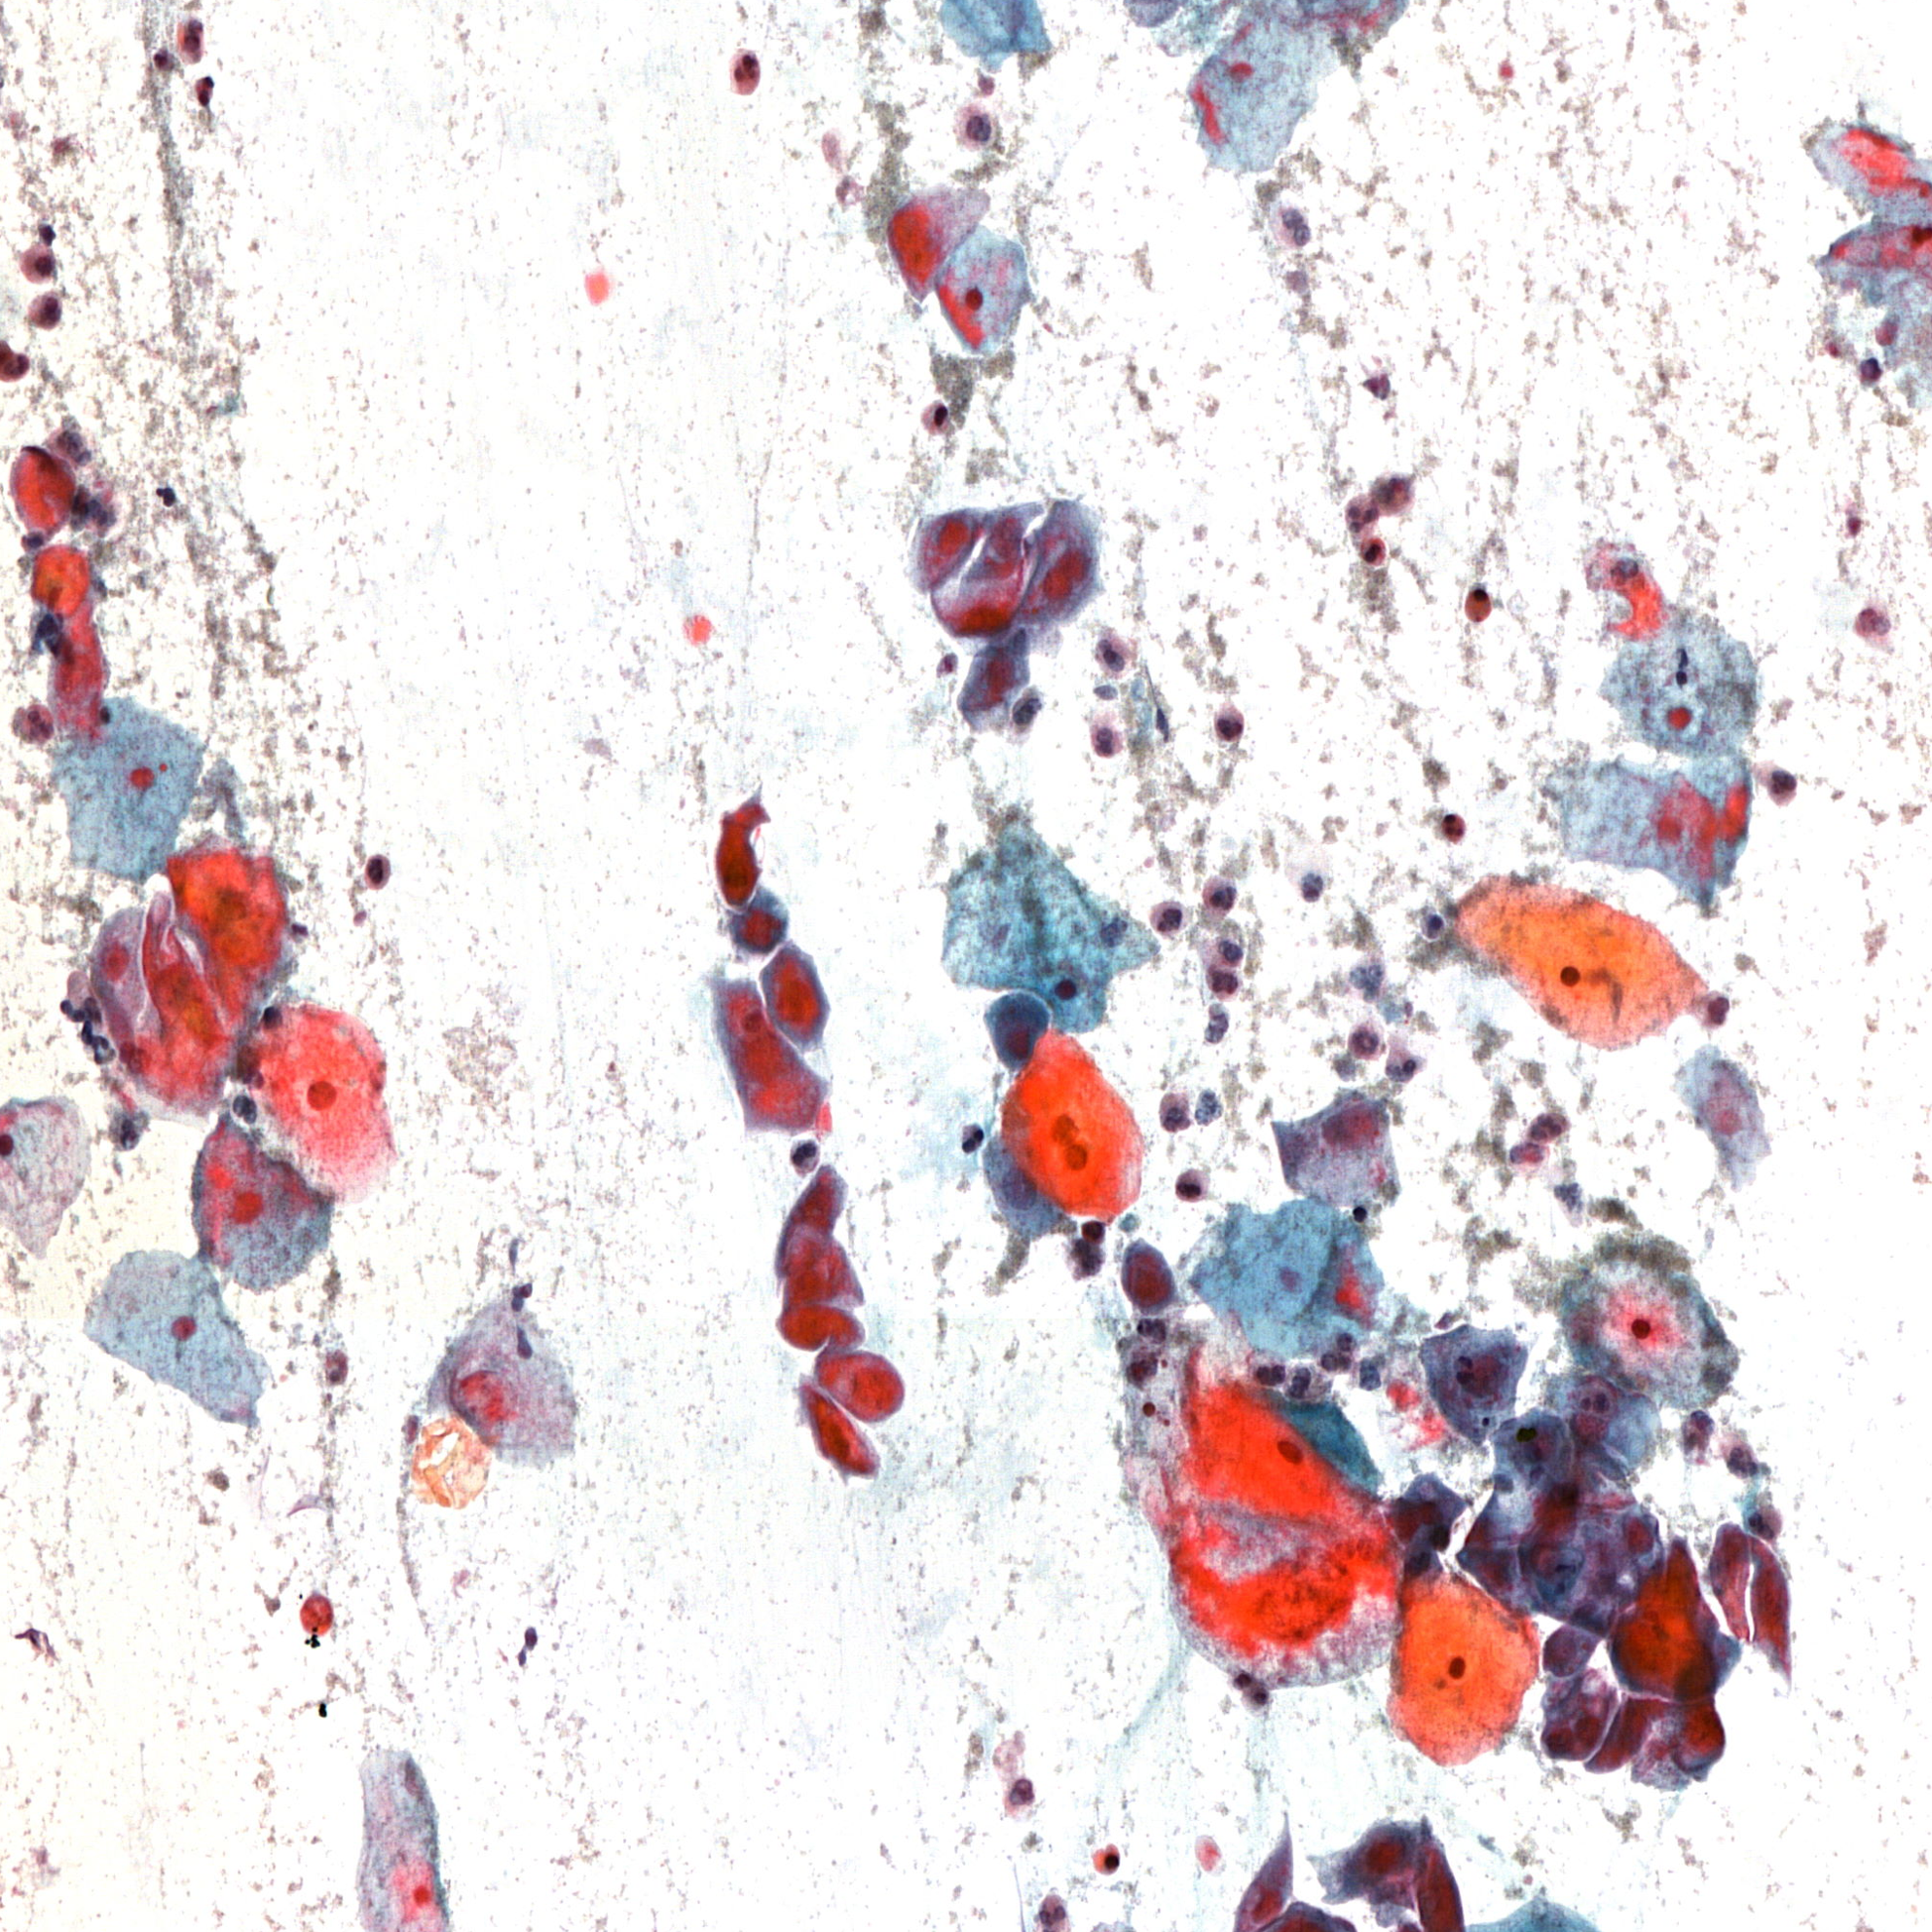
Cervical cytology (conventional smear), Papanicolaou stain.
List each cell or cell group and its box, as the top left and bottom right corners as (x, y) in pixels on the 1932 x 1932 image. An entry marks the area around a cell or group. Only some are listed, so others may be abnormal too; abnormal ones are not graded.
1. Not interpretable: (856, 0), (1137, 152)
2. Not interpretable: (1809, 209), (1932, 477)
3. Normal cells (NILM): (10, 1157), (358, 1513)
4. Abnormal epithelial cells: (1293, 1232), (1613, 1516)
5. Not interpretable: (347, 1216), (658, 1546)
6. Normal cells (NILM): (1286, 1493), (1641, 1849)